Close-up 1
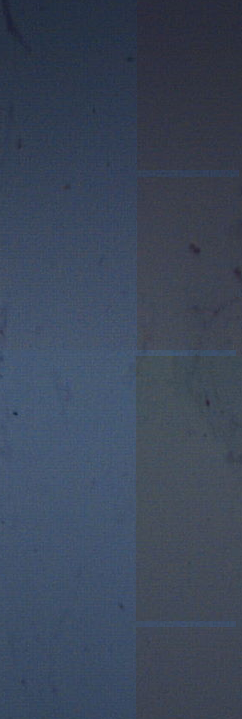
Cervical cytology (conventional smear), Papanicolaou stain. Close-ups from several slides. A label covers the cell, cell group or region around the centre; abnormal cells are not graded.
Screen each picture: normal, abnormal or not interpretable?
Classified as not suitable for evaluation.
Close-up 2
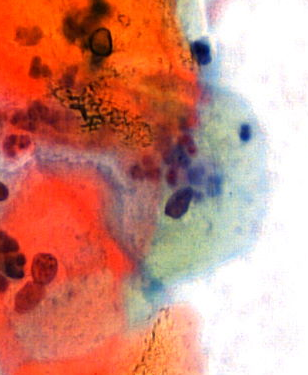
Normal, NILM.
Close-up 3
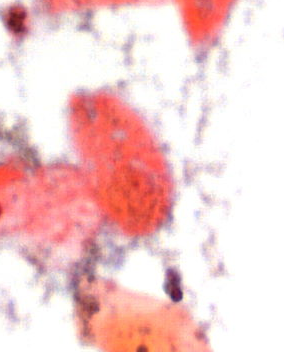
Read as not suitable for evaluation.
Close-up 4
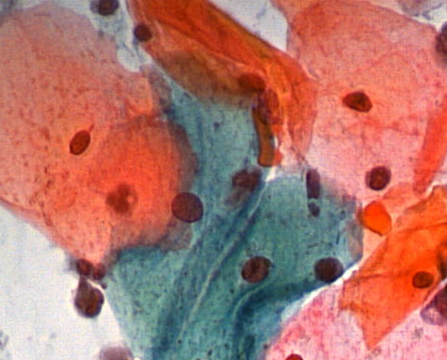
Read as normal, NILM.
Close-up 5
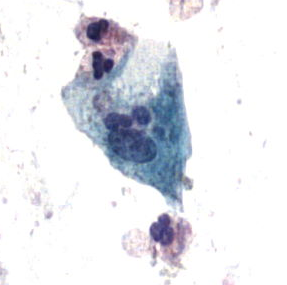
Classified as normal, NILM.
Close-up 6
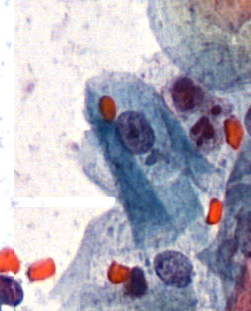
Interpretation: normal, NILM.